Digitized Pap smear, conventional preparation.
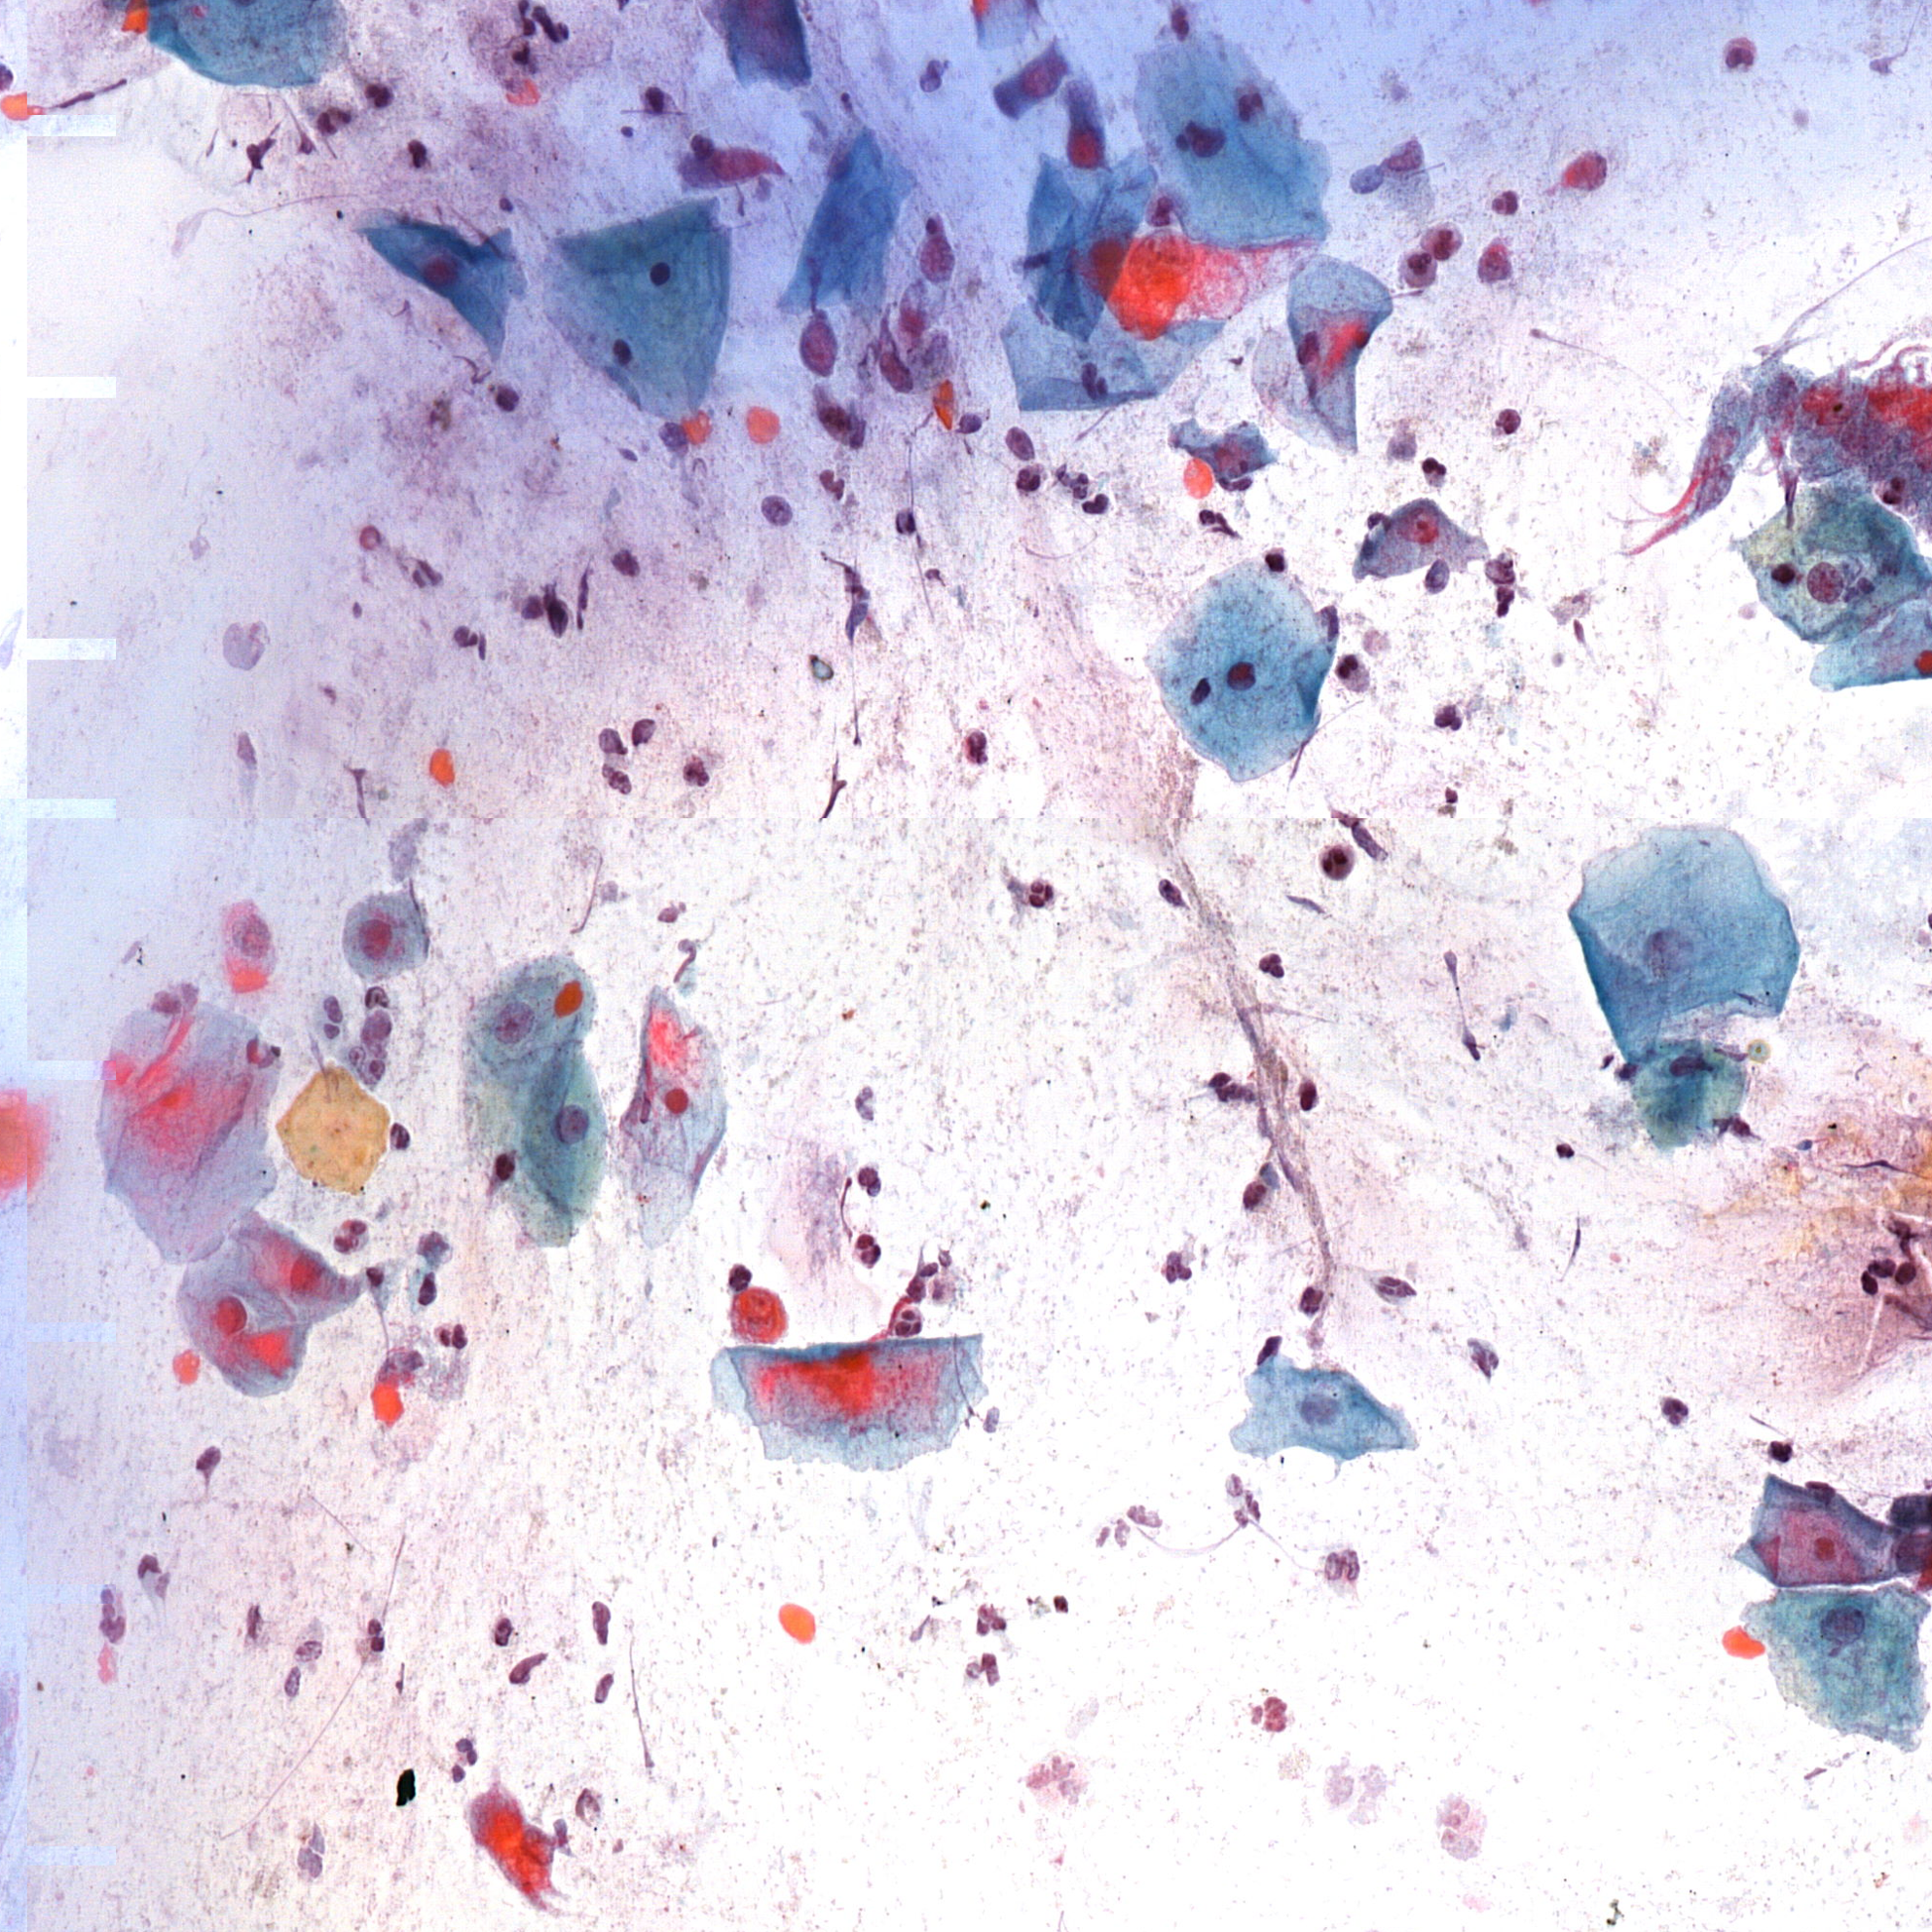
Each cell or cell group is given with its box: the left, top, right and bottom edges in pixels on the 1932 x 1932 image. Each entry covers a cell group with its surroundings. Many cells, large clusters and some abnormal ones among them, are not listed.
Epithelial cell abnormality: left=1020, top=0, right=1422, bottom=340; left=1661, top=330, right=1932, bottom=774
Negative for intraepithelial lesion or malignancy (NILM): left=1215, top=174, right=1484, bottom=430; left=1070, top=481, right=1407, bottom=857